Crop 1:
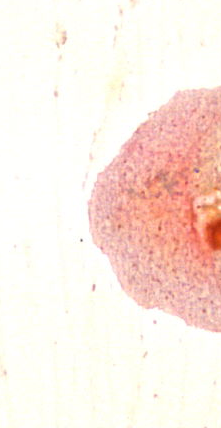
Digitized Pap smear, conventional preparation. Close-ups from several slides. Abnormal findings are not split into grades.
Read as unsuitable for assessment.
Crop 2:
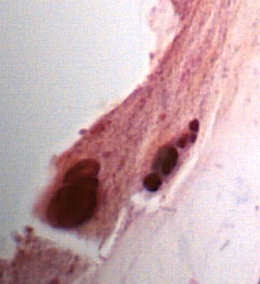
Read as unsuitable for assessment.
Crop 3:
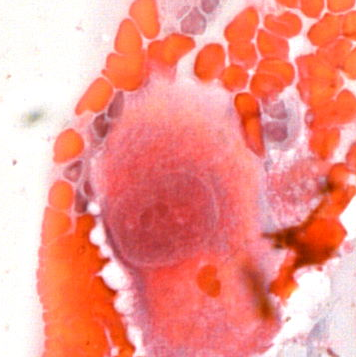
Abnormal cells (epithelial cell abnormality).
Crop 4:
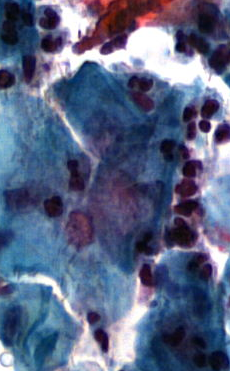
Read as no epithelial abnormality (NILM).